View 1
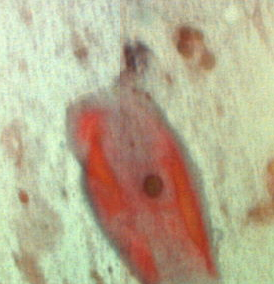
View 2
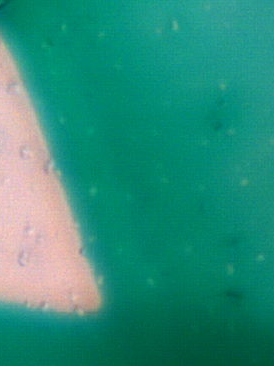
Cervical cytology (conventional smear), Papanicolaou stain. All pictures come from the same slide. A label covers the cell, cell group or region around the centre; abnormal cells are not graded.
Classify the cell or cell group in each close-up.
View 1: no epithelial abnormality (NILM)
View 2: unsuitable for assessment